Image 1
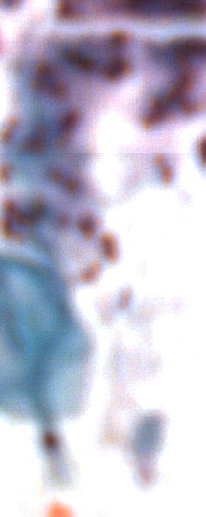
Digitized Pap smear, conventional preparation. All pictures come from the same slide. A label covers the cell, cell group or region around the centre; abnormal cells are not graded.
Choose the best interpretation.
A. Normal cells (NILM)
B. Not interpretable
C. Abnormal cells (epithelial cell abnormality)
B. Not interpretable
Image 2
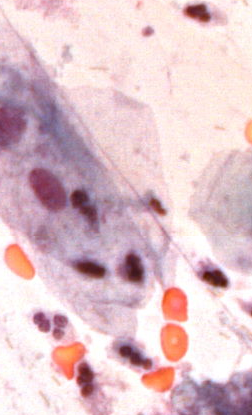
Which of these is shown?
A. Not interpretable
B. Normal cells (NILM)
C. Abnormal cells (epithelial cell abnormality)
A. Not interpretable
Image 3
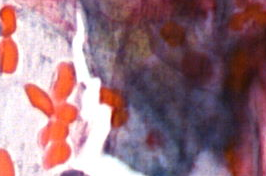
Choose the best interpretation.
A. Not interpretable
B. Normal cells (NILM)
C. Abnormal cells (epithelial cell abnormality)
A. Not interpretable